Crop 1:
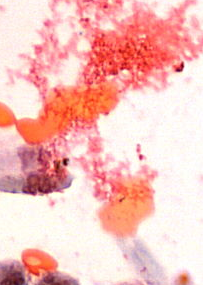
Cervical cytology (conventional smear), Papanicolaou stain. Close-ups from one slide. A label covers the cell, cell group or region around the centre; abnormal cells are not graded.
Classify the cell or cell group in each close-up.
Read as unsuitable for assessment.
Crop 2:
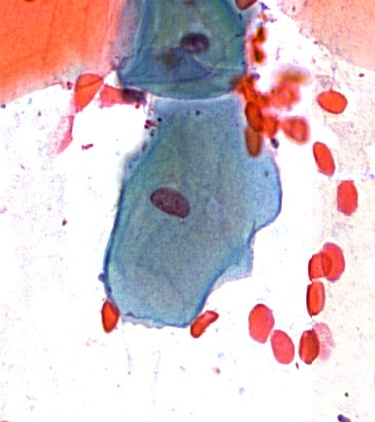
Interpretation: normal, NILM.
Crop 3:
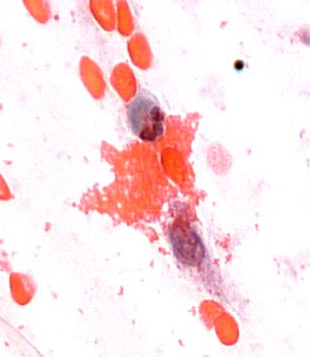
Unsuitable for assessment.
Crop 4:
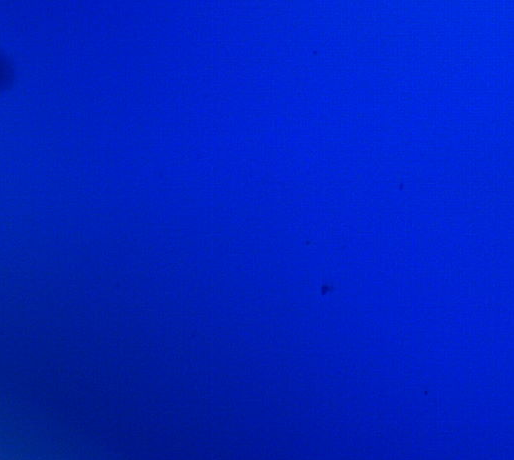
Classified as unsuitable for assessment.
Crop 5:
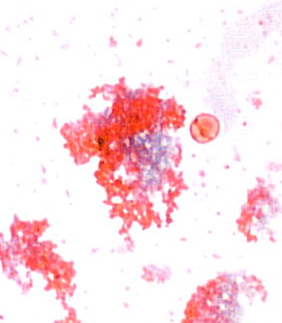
Unsuitable for assessment.